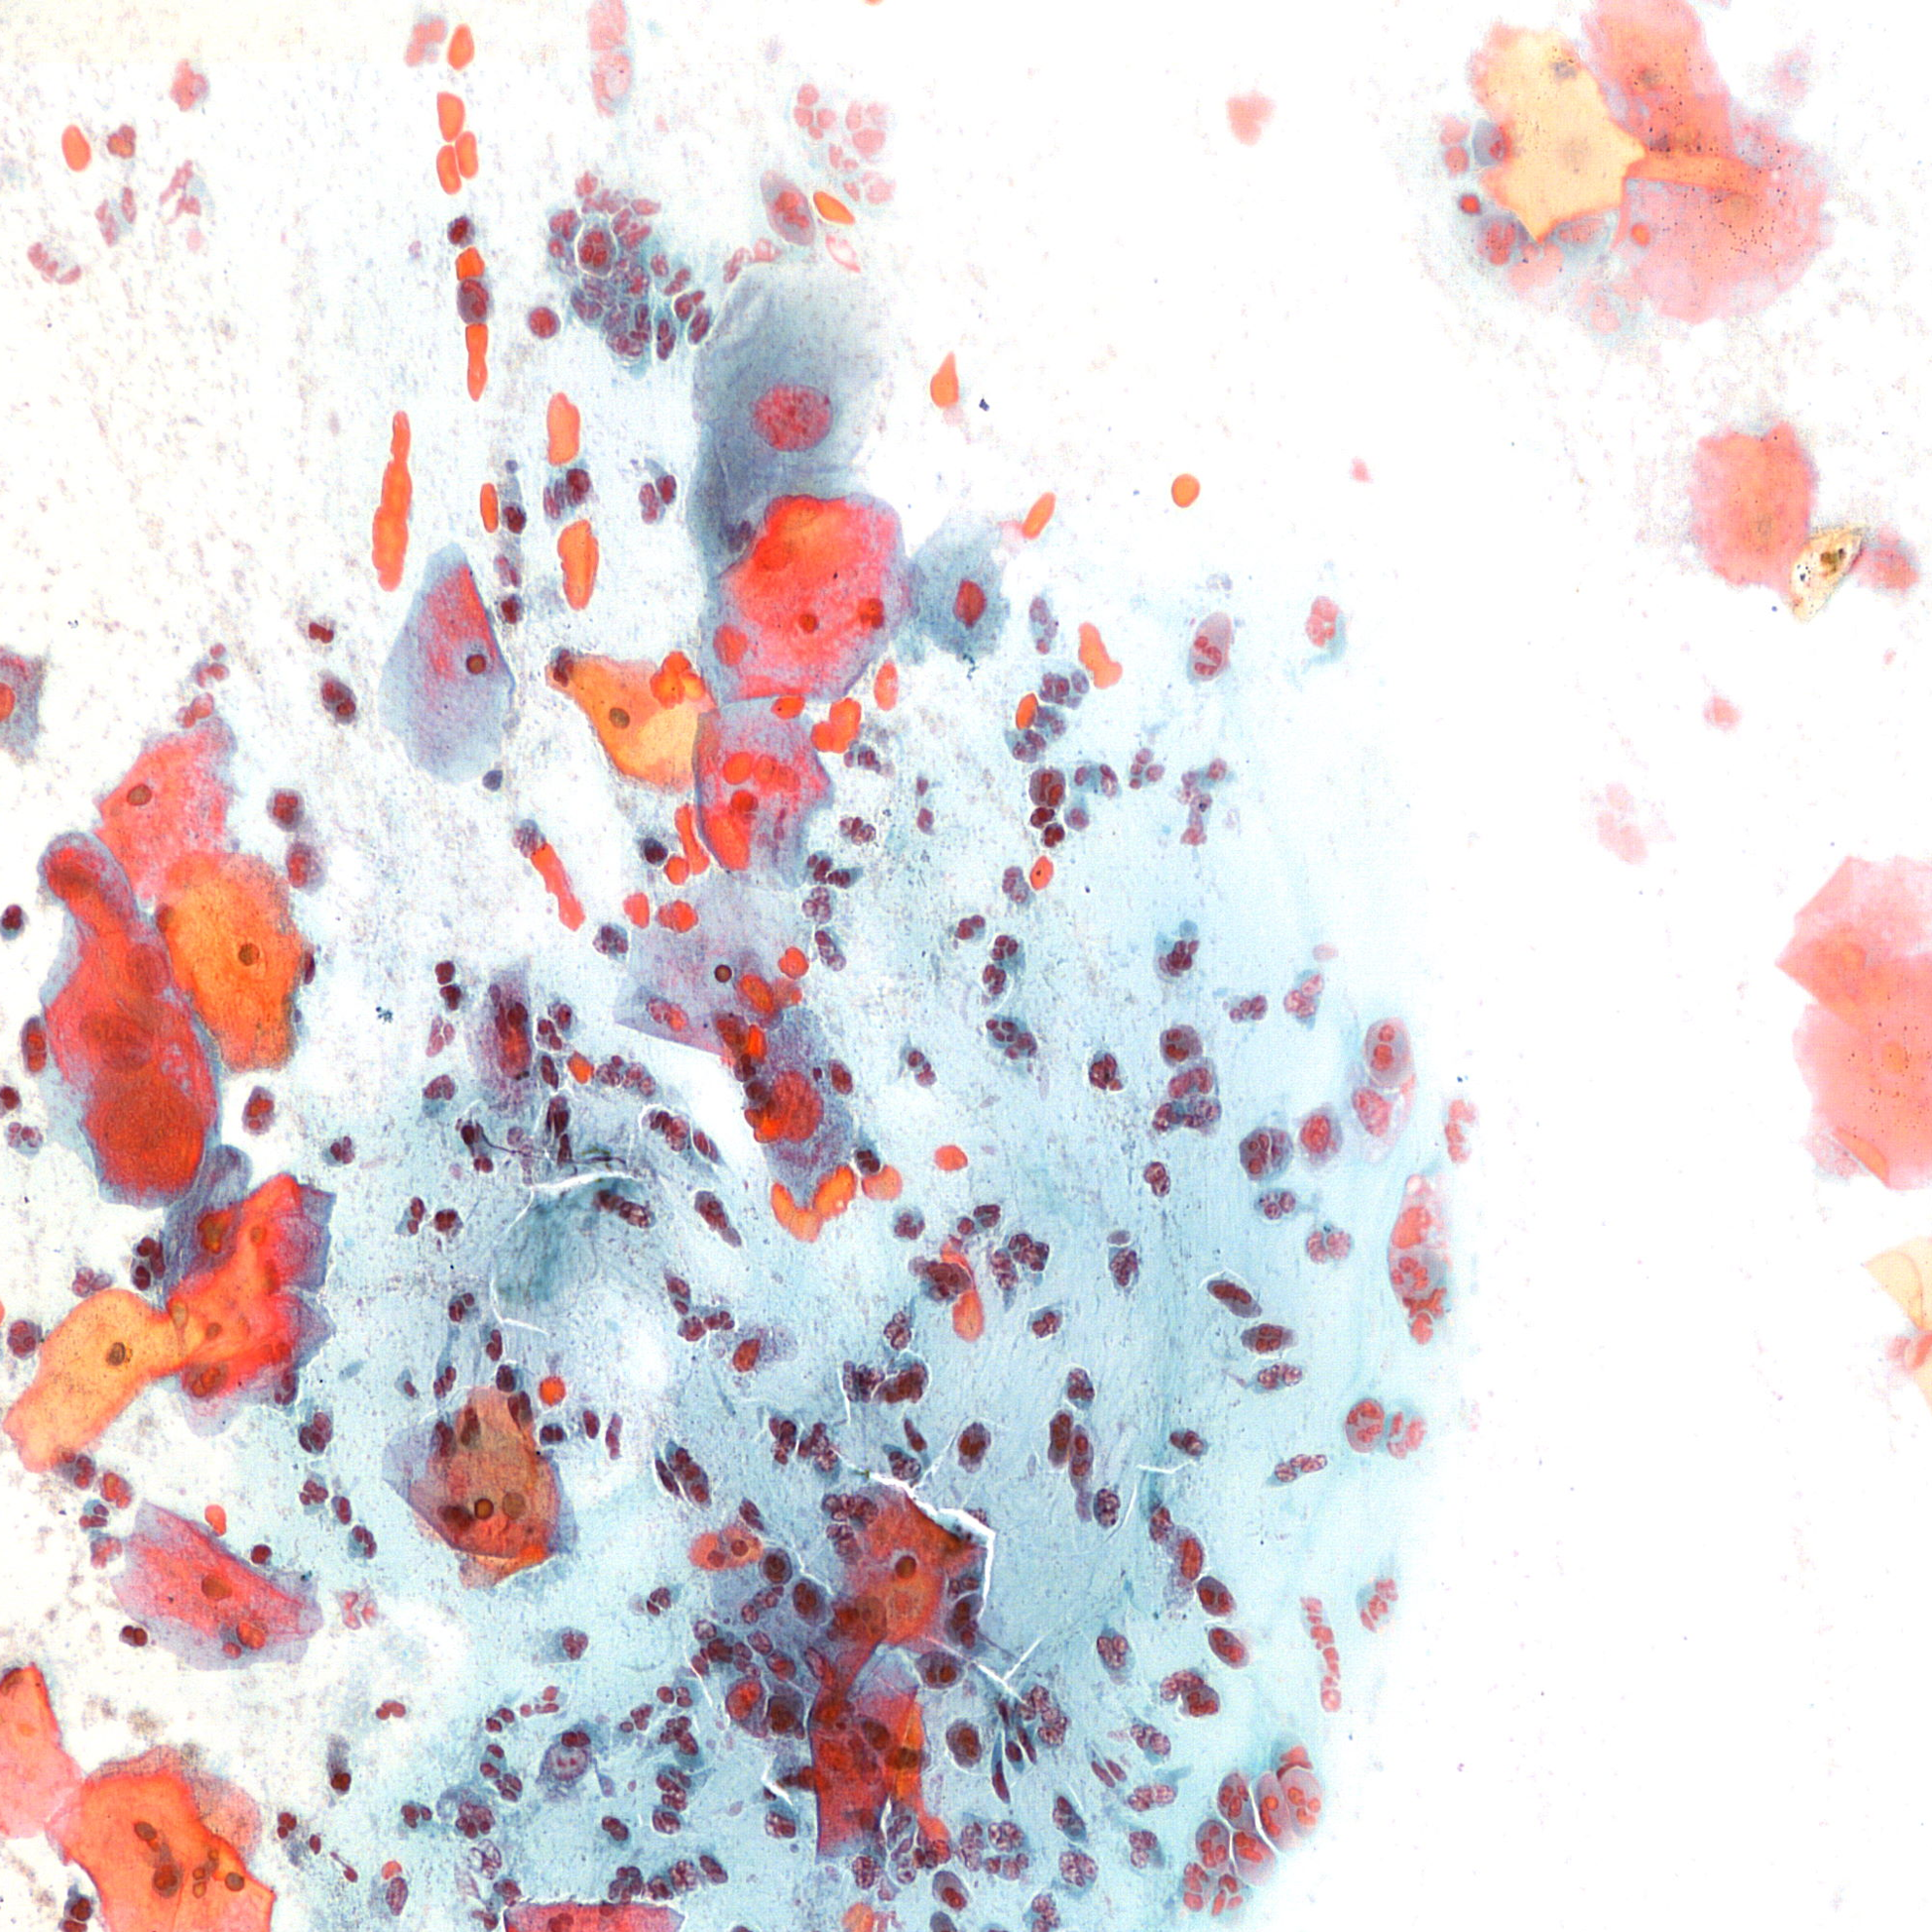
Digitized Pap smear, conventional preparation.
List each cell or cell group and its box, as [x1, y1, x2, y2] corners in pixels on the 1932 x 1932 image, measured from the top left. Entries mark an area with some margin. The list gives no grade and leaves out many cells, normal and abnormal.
Not suitable for evaluation: [1564, 49, 1915, 407]; [1702, 762, 1932, 1309]